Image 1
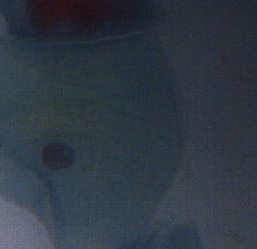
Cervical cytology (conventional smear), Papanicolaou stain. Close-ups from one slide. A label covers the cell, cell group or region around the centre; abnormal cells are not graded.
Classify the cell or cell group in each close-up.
Classified as not suitable for evaluation.
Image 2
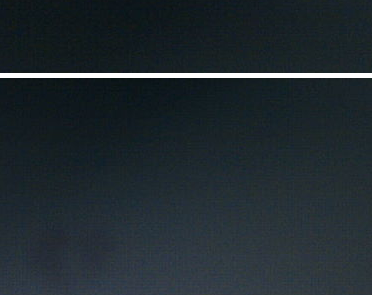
Seen here: not suitable for evaluation.
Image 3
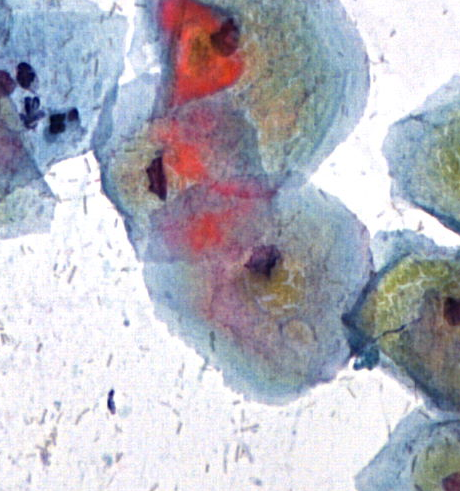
No epithelial abnormality (NILM).
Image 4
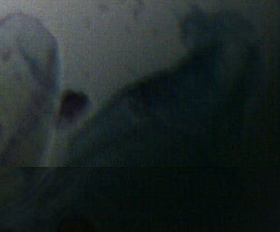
Read as not suitable for evaluation.
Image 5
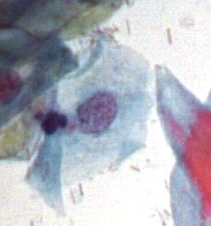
Read as abnormal epithelial cells.
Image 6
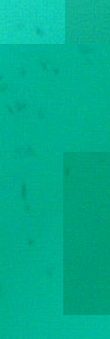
Classified as not suitable for evaluation.